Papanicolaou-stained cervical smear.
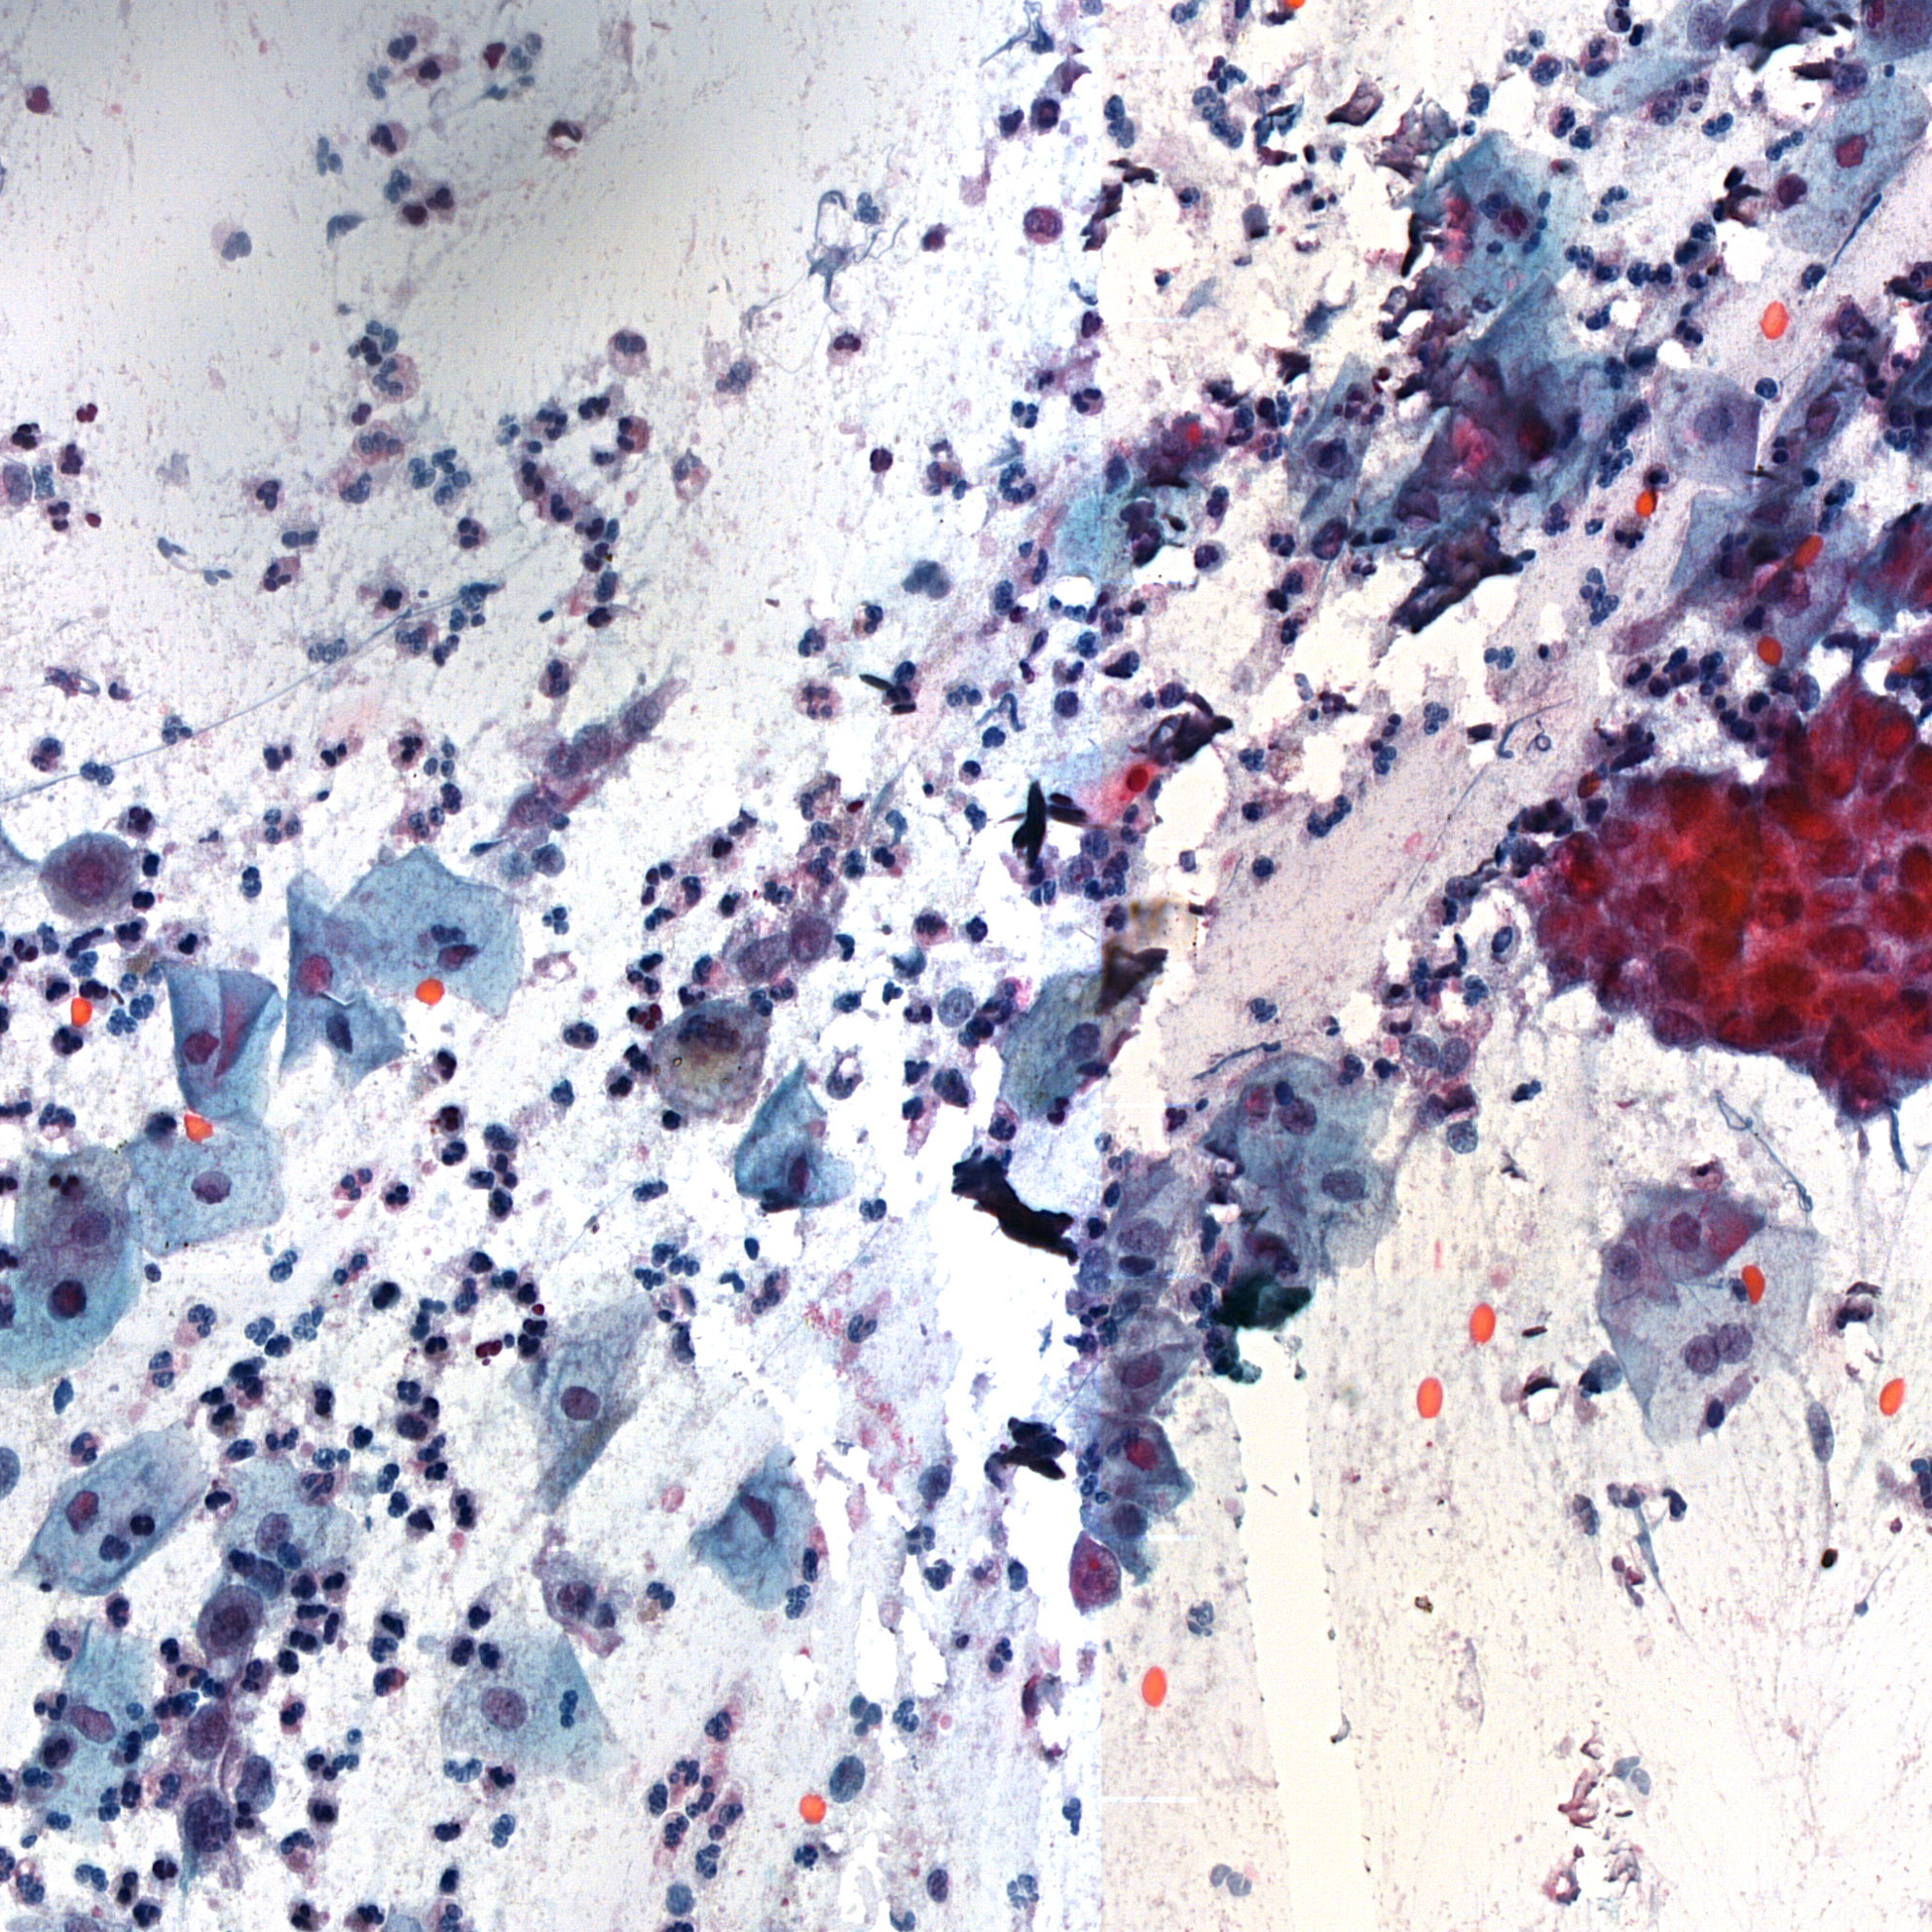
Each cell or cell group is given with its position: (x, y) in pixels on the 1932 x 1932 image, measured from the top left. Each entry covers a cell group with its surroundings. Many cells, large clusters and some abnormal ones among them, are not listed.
1. Not interpretable: (1728, 5)
2. Normal cells (NILM): (1845, 171)
3. Abnormal epithelial cells: (1853, 765)
4. Normal cells (NILM): (79, 880)
5. Abnormal epithelial cells: (1710, 939)
6. Normal cells (NILM): (1047, 1052)
7. Not interpretable: (789, 1147)
8. Normal cells (NILM): (1668, 1245)
9. Normal cells (NILM): (575, 1376)
10. Not interpretable: (278, 1523)